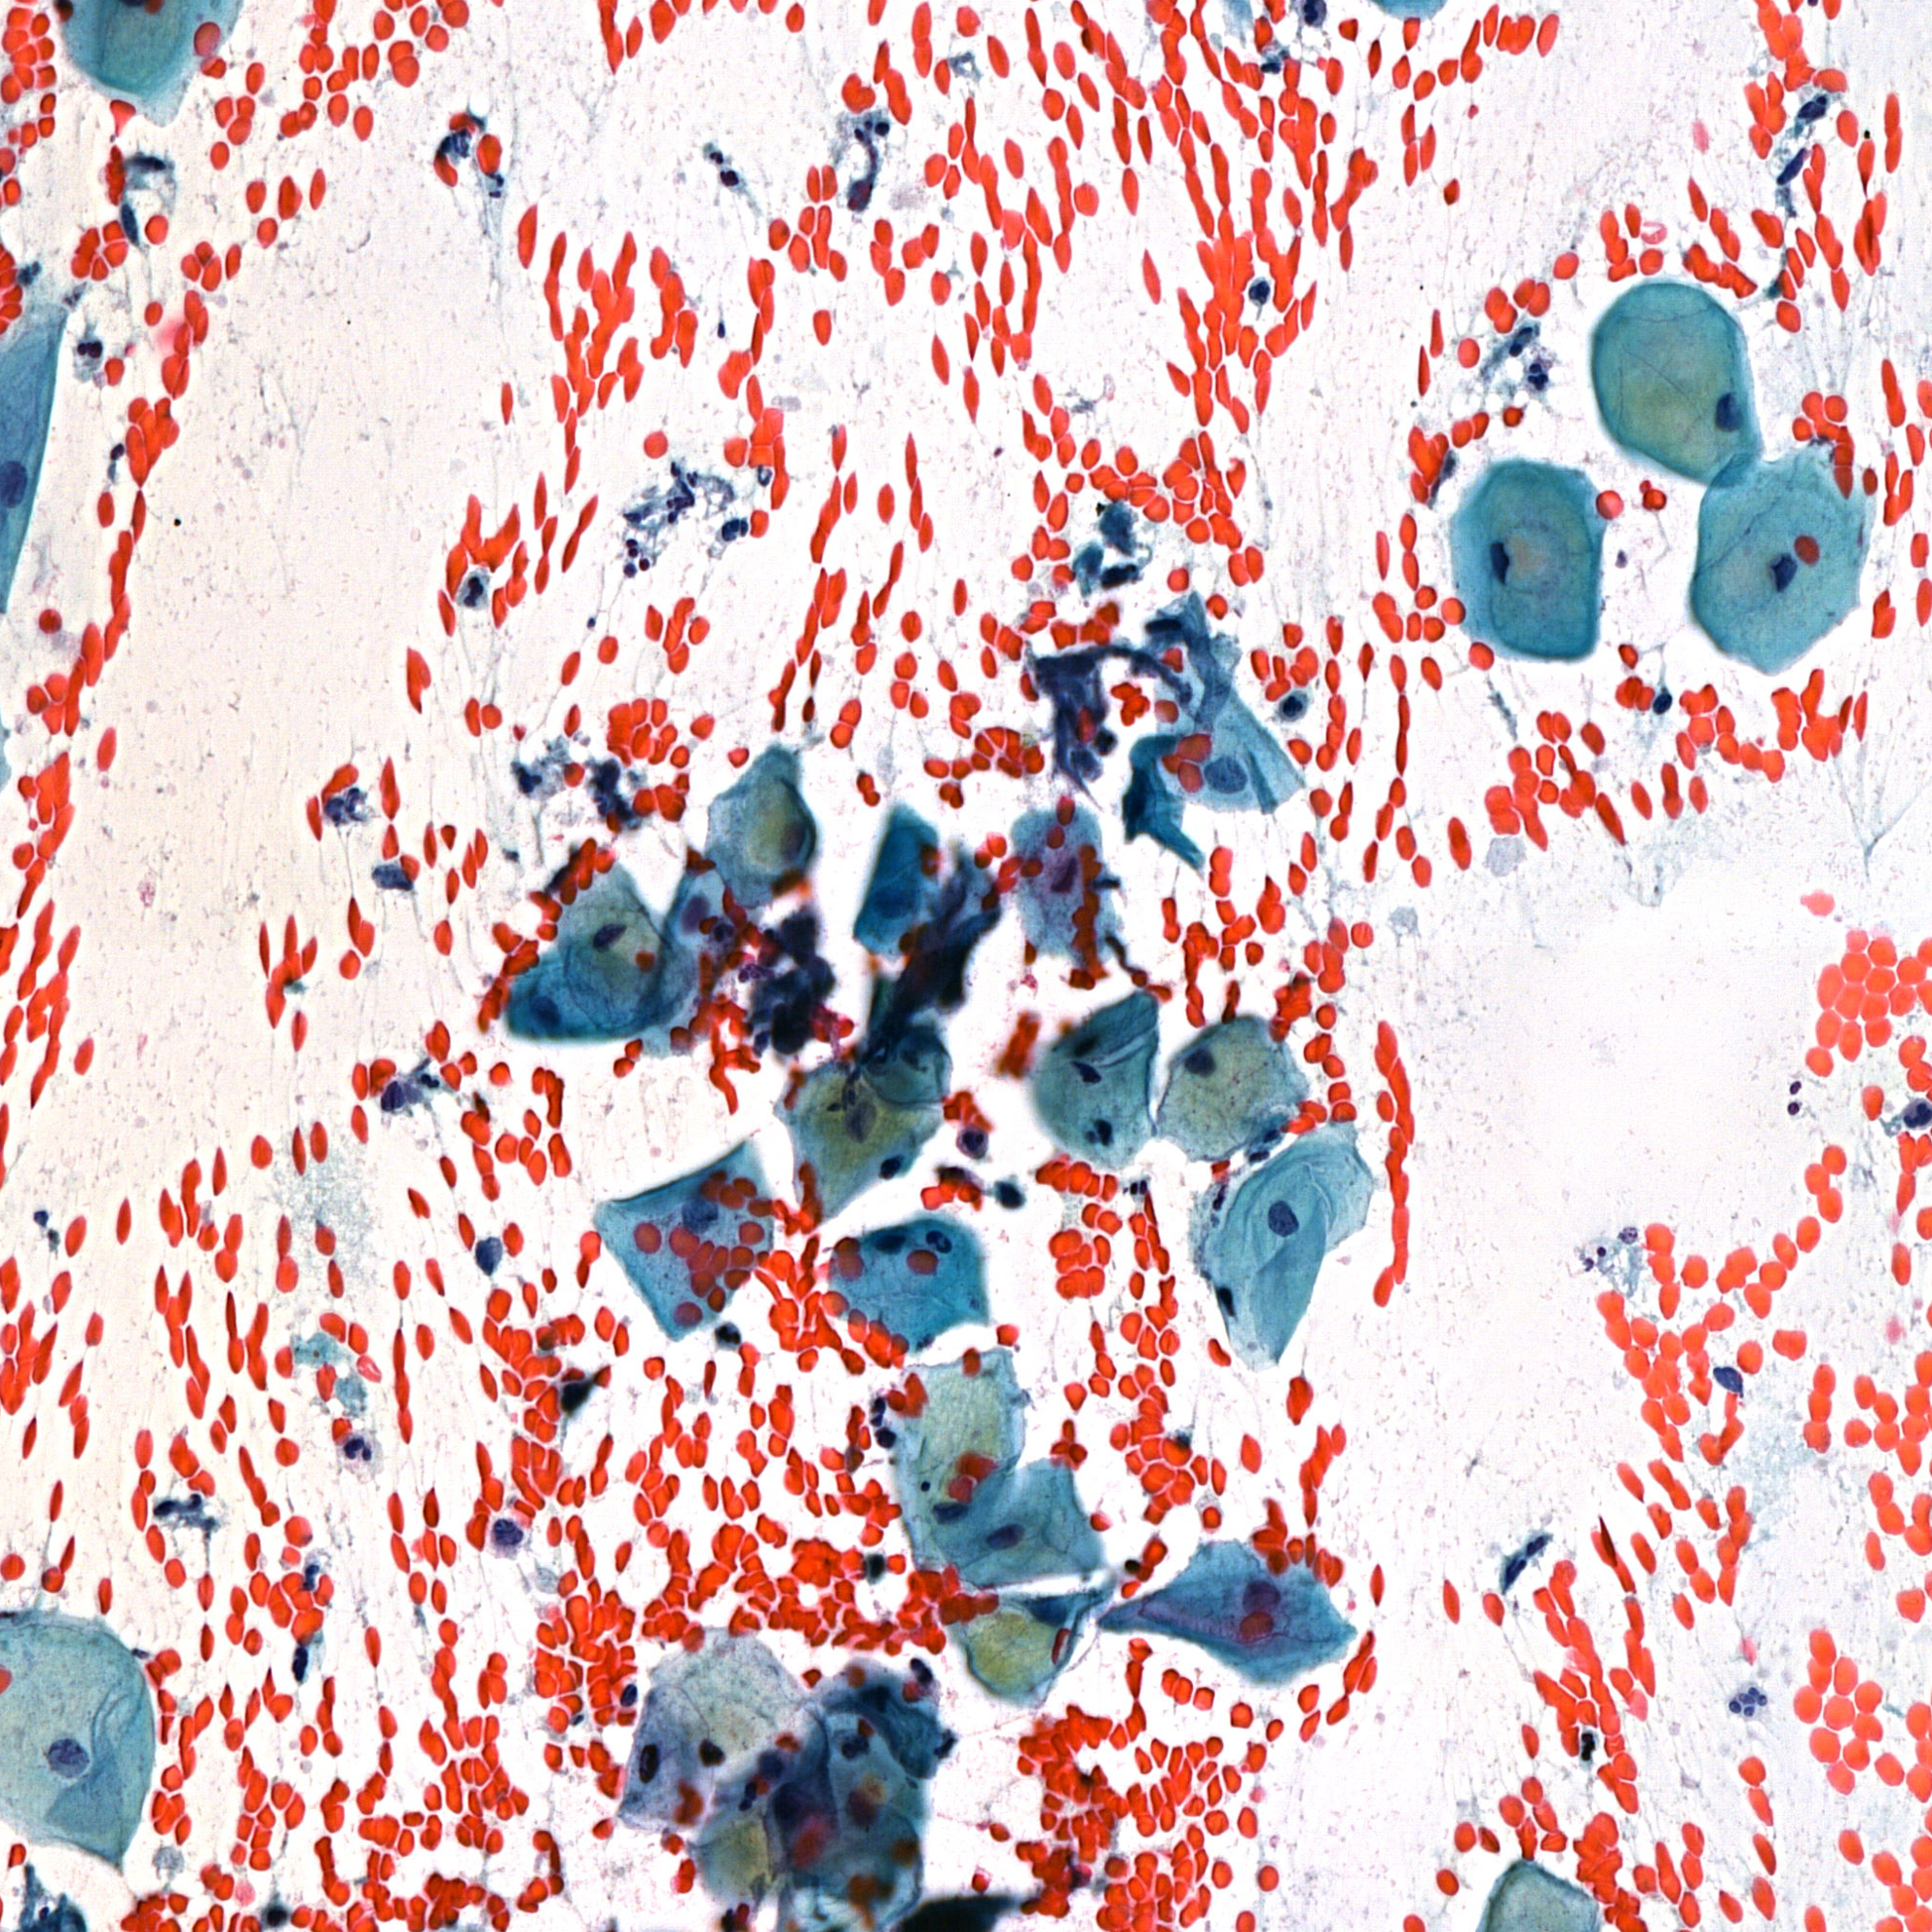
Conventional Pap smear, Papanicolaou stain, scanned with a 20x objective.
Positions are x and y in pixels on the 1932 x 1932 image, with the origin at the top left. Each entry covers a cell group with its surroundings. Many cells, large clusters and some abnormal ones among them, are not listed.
1. Normal, NILM: x=1530, y=557
2. Normal, NILM: x=1203, y=751
3. Normal, NILM: x=1079, y=929
4. Normal, NILM: x=606, y=973
5. Normal, NILM: x=1167, y=1092
6. Normal, NILM: x=870, y=1098
7. Normal, NILM: x=1277, y=1244
8. Normal, NILM: x=1258, y=1616
9. Normal, NILM: x=85, y=1725